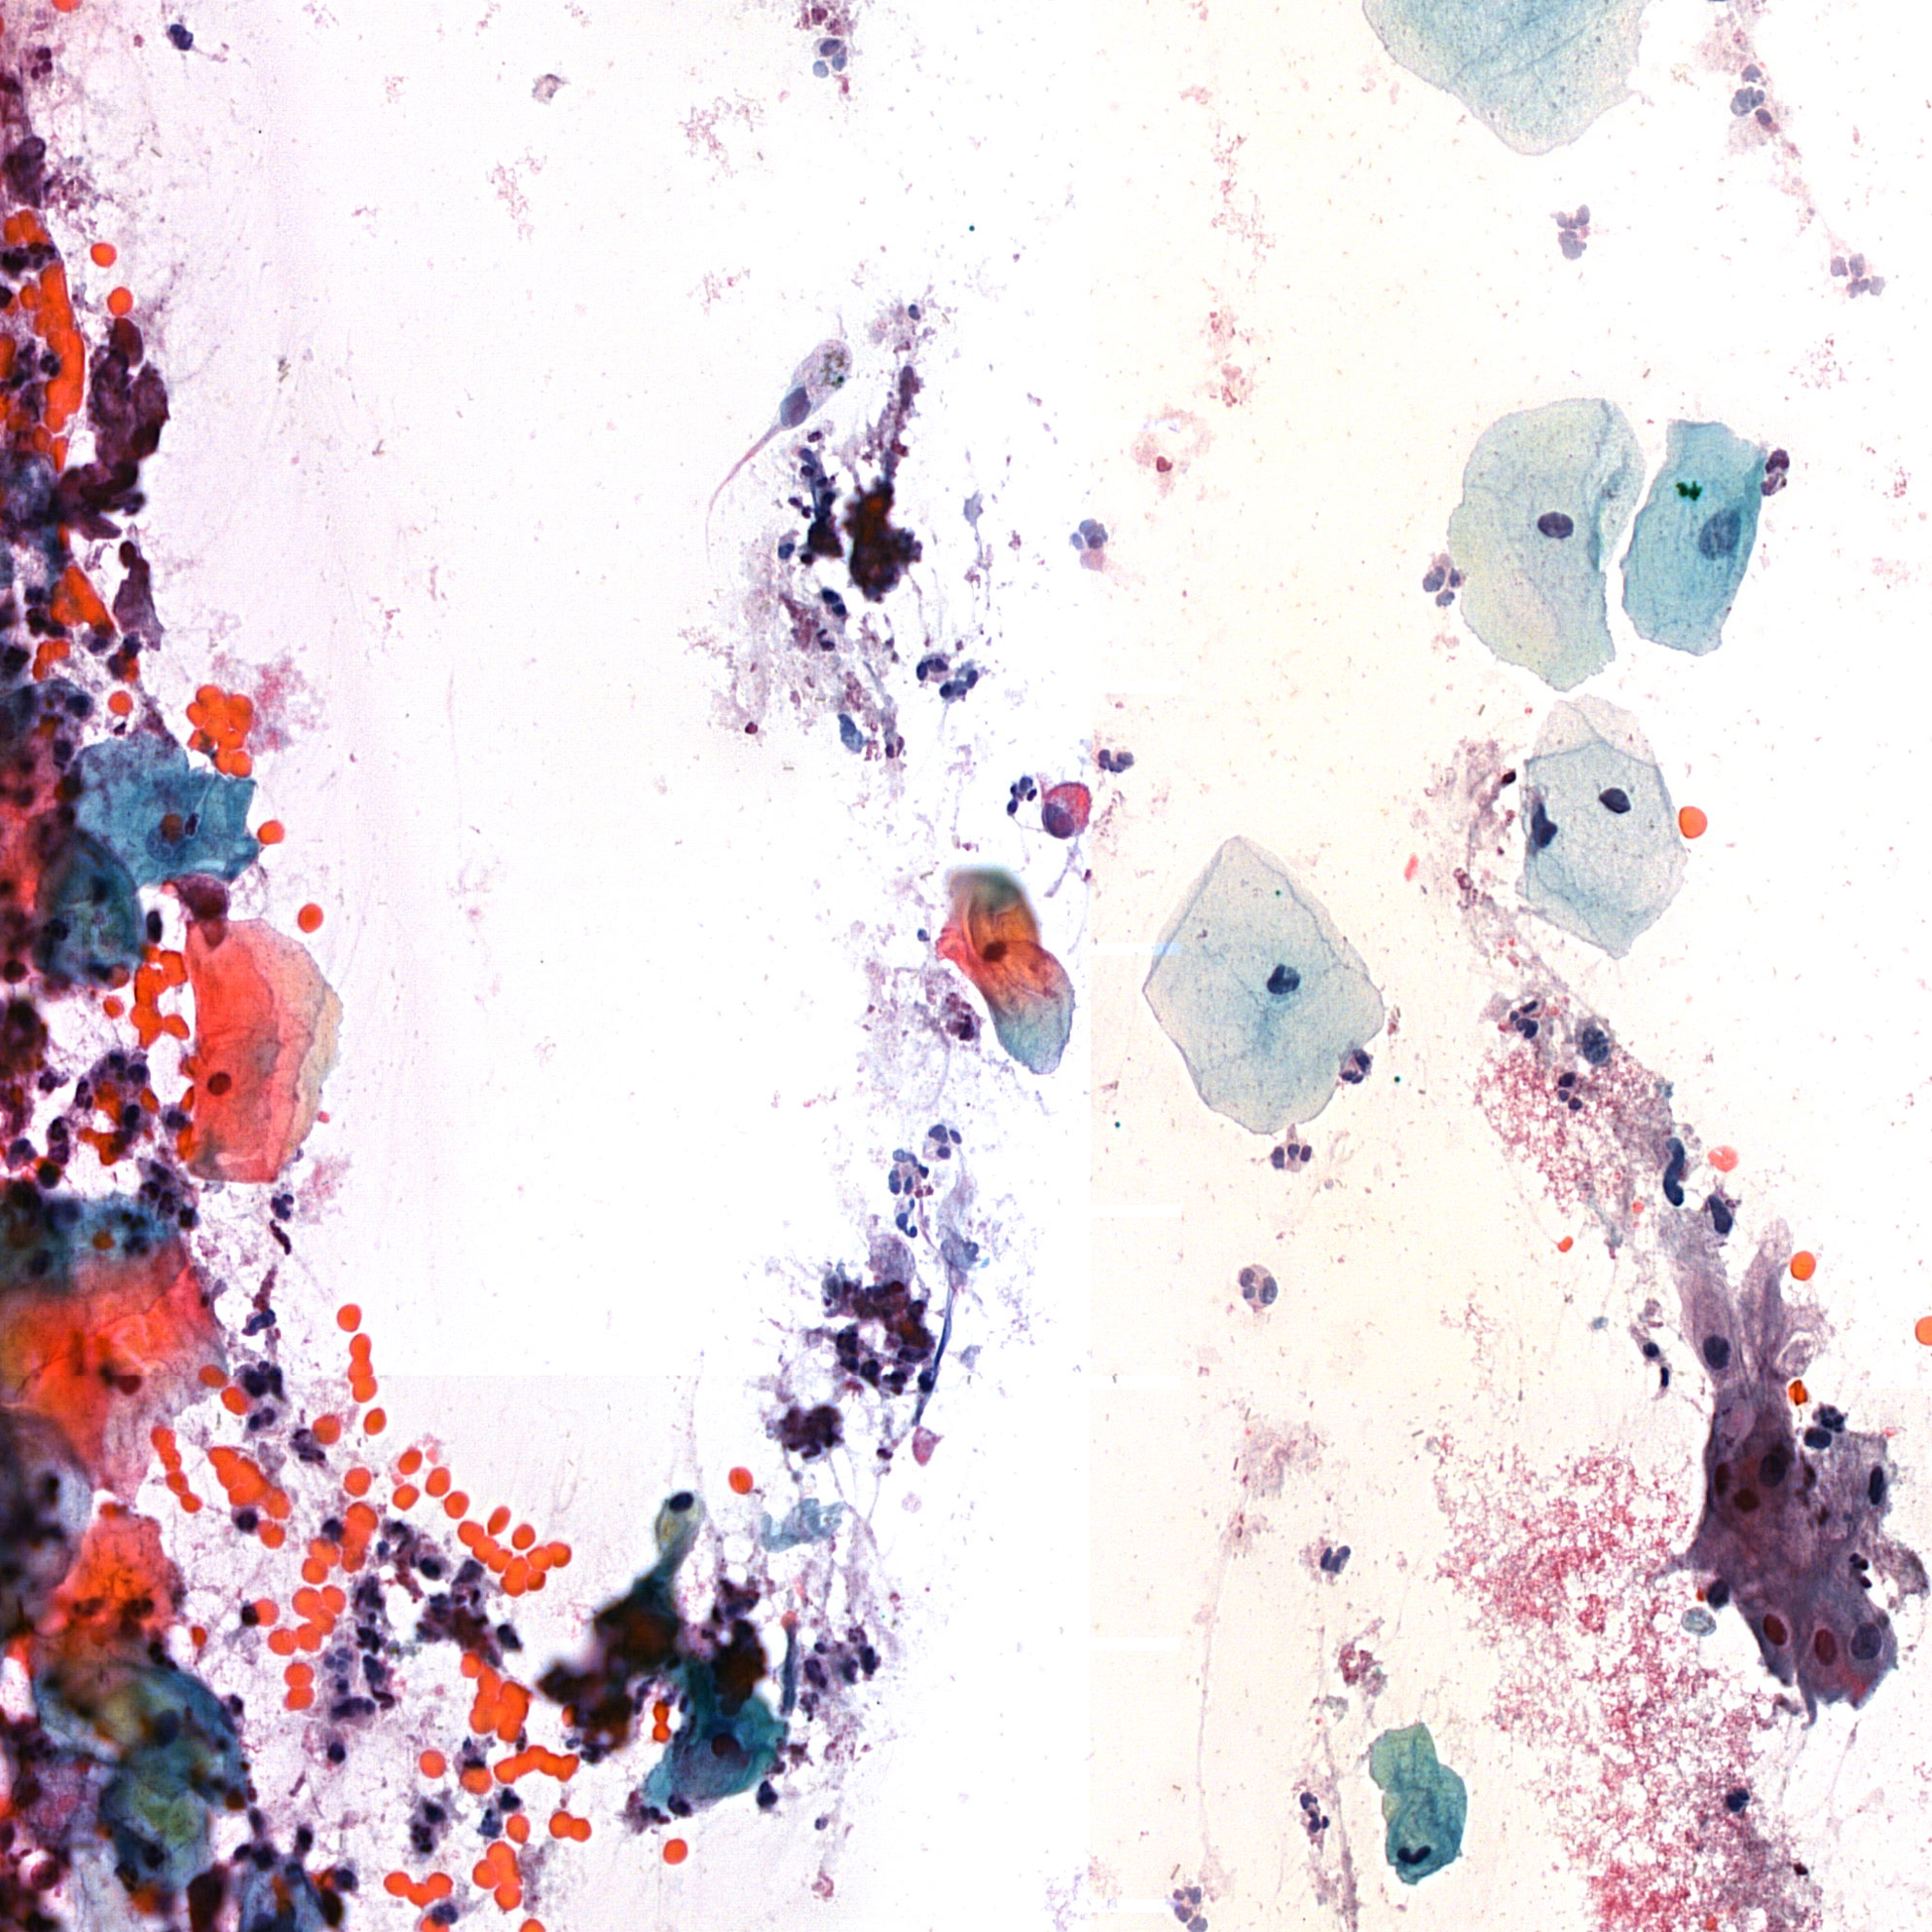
Cervical cytology (conventional smear), Papanicolaou stain.
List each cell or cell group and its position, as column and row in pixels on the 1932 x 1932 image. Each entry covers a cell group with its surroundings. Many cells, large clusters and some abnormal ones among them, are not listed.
Normal, NILM at column 1693, row 534
Normal, NILM at column 1012, row 969
Normal, NILM at column 718, row 1751
Normal, NILM at column 1422, row 1814